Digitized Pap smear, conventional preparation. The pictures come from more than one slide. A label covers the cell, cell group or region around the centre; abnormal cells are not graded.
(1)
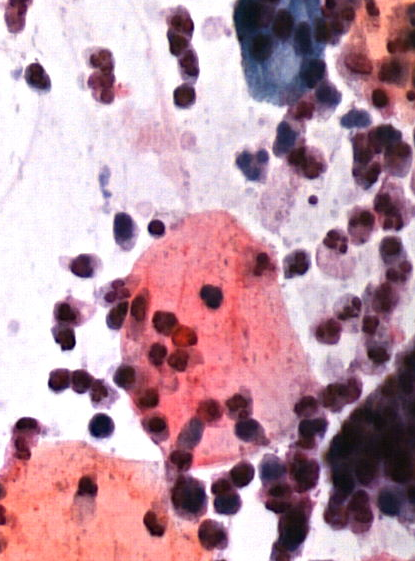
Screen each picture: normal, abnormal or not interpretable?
Interpretation: no epithelial abnormality (NILM).
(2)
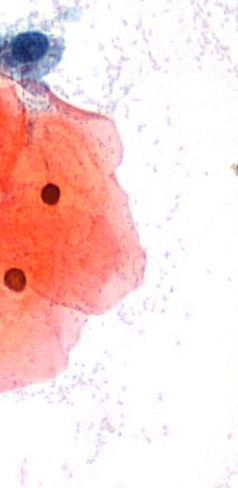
Read as no epithelial abnormality (NILM).
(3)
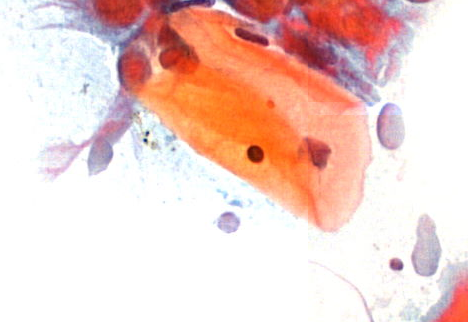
Classified as no epithelial abnormality (NILM).
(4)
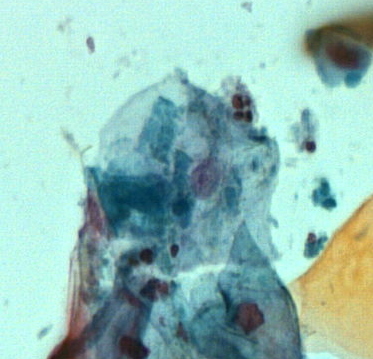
No epithelial abnormality (NILM).
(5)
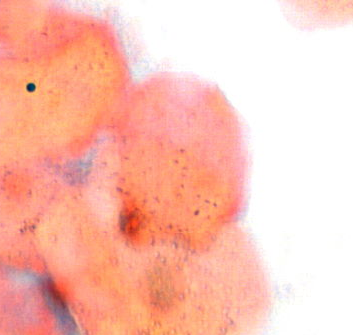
Seen here: not interpretable.